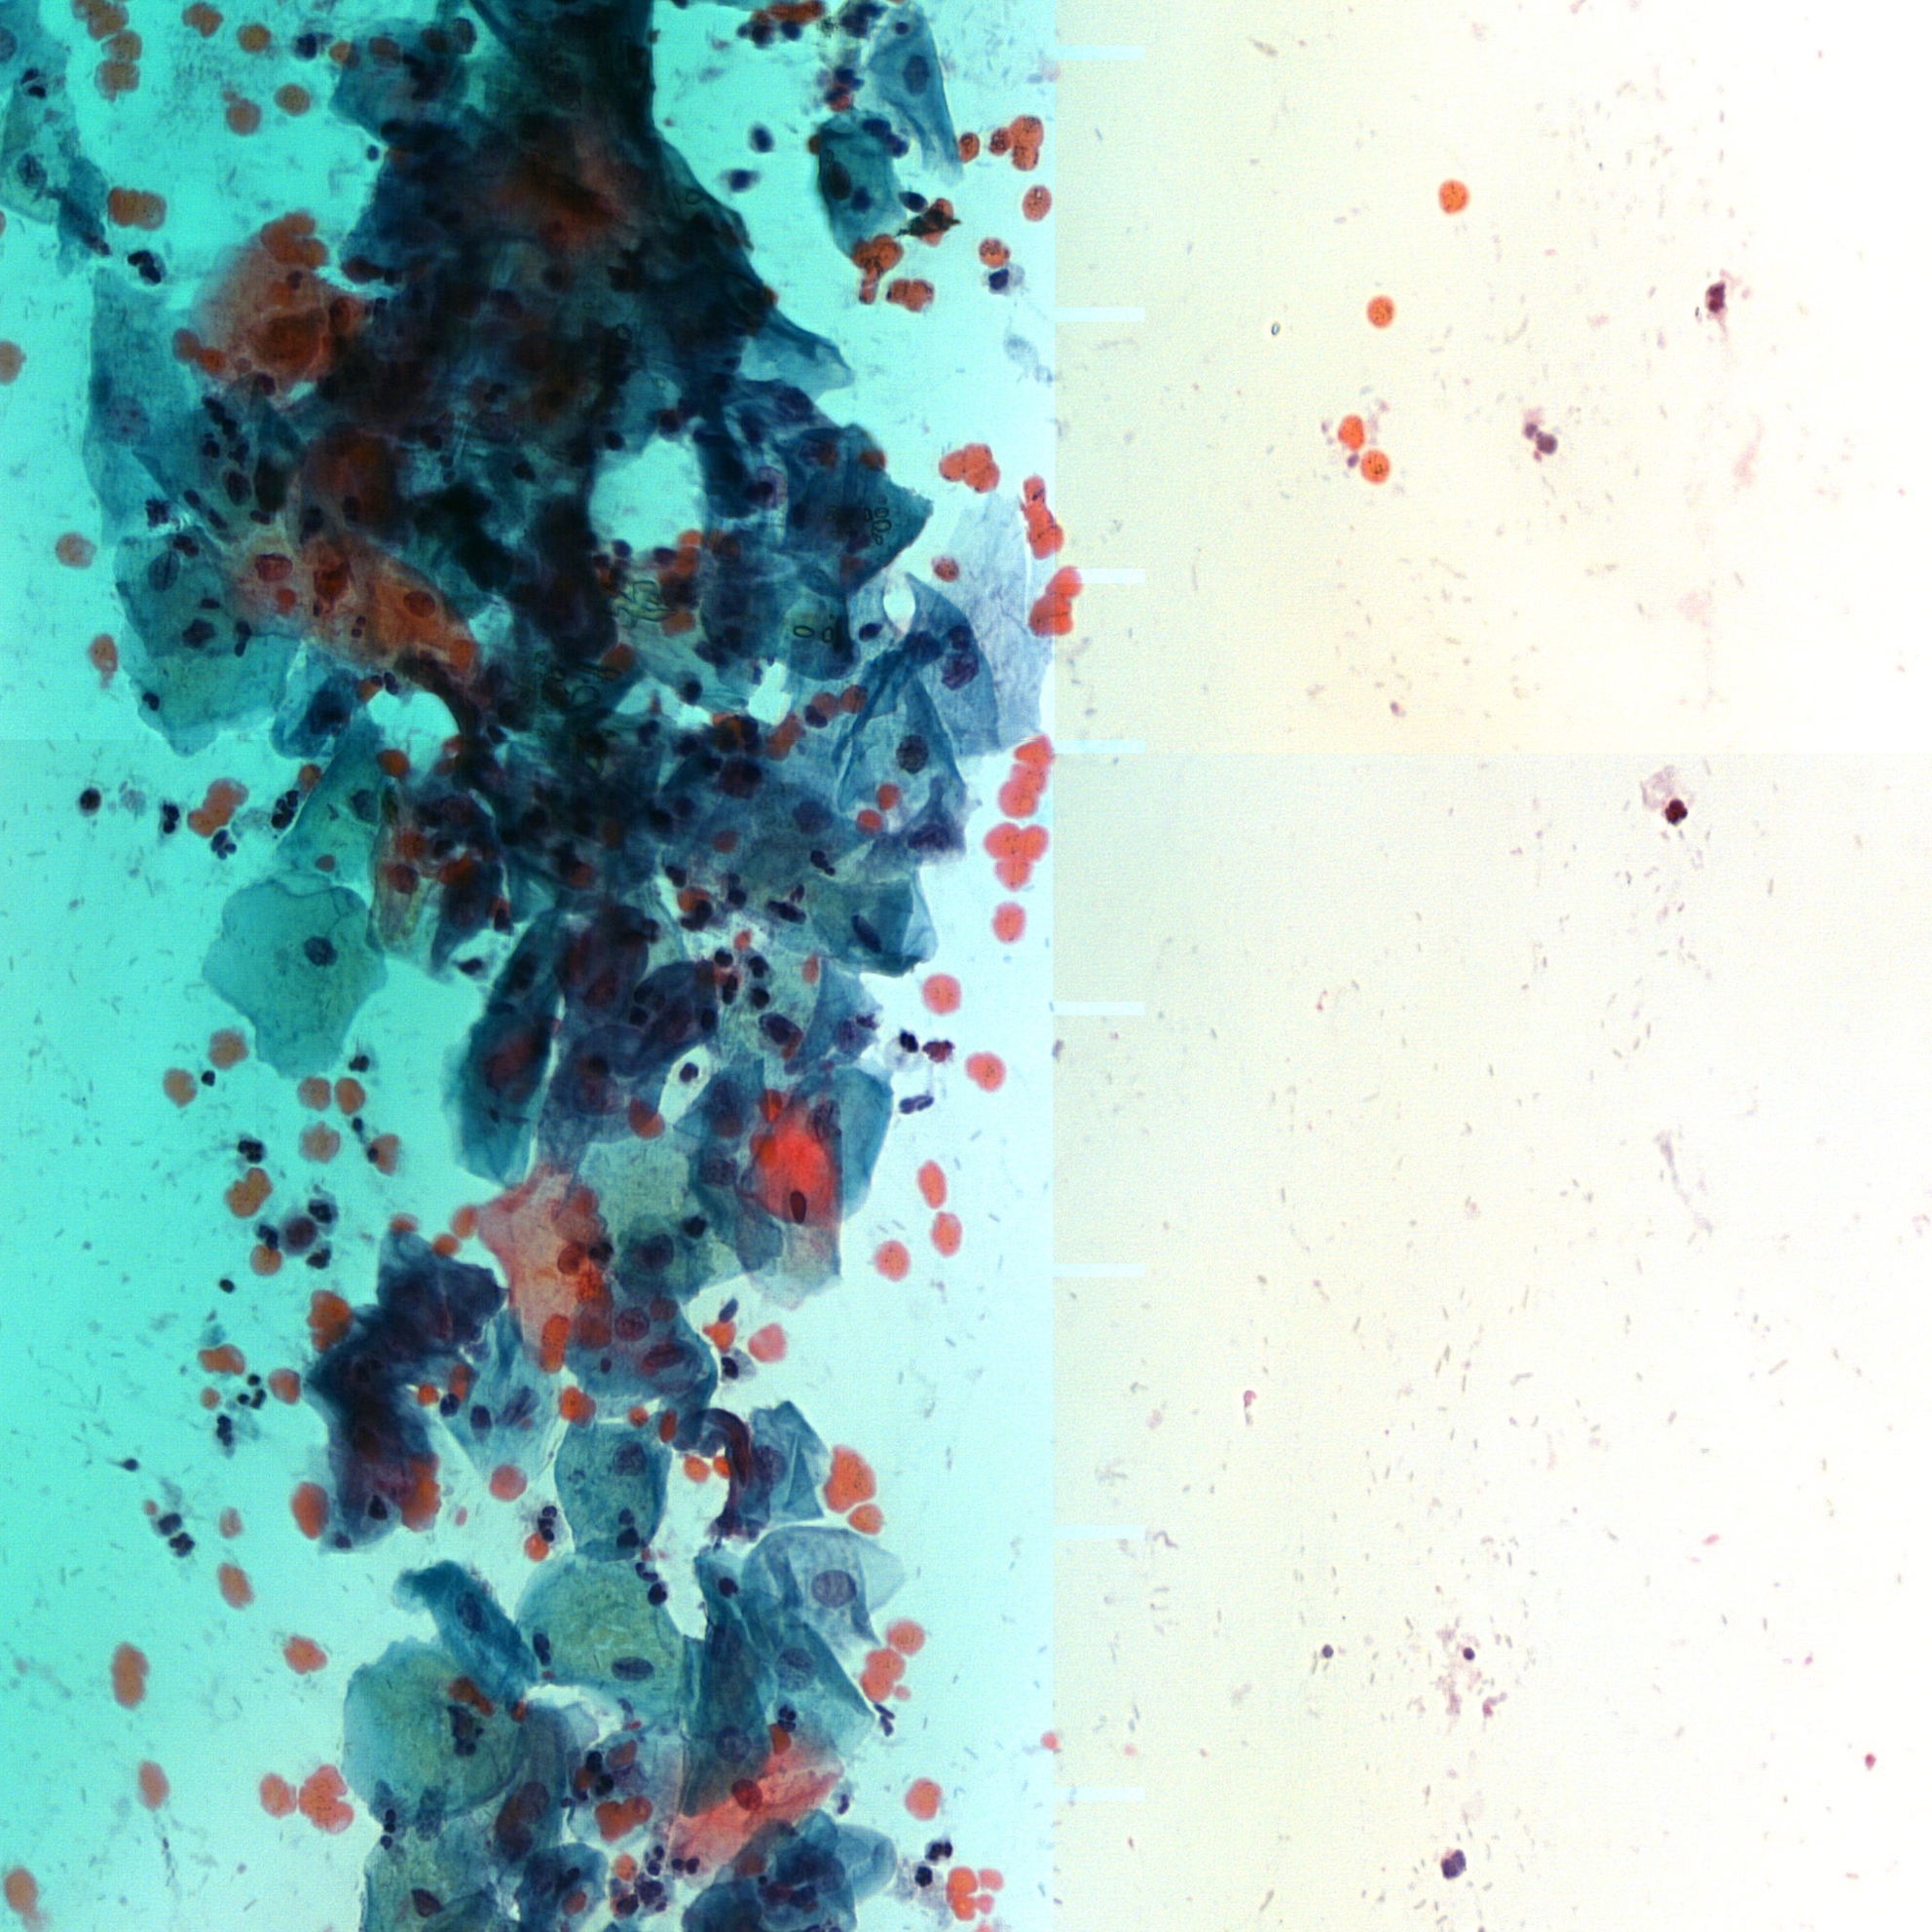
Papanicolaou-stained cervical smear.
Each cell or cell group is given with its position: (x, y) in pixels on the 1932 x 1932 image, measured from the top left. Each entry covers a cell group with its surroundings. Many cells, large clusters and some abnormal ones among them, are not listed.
Abnormal cells (epithelial cell abnormality): (406, 717)
Normal, NILM: (965, 56); (985, 639); (344, 877)